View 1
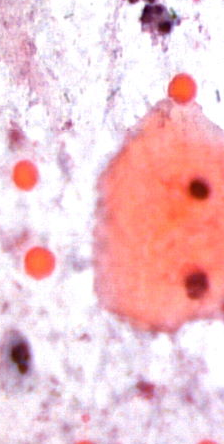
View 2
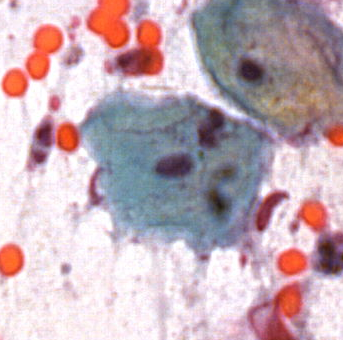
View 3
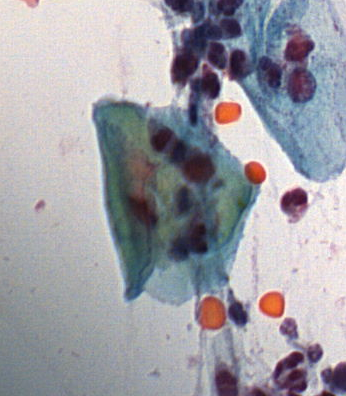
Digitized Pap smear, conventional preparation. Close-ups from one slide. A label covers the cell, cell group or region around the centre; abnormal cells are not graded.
View 1: no epithelial abnormality (NILM)
View 2: no epithelial abnormality (NILM)
View 3: no epithelial abnormality (NILM)